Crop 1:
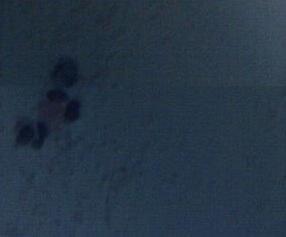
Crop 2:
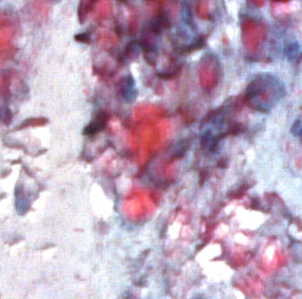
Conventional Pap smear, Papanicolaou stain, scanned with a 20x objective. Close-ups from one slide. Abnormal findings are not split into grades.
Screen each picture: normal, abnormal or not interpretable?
Crop 1: unsuitable for assessment
Crop 2: unsuitable for assessment